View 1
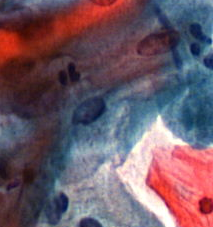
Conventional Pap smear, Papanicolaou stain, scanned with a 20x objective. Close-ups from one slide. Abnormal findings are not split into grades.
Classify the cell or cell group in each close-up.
Classified as normal cells (NILM).
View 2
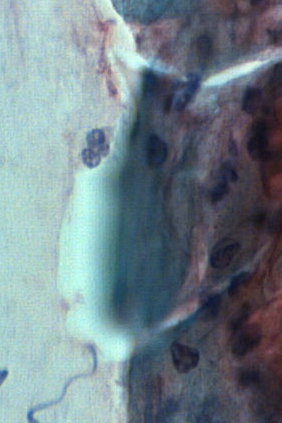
Normal cells (NILM).
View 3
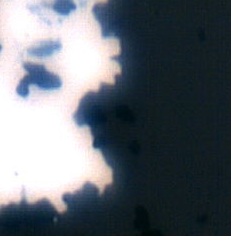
Interpretation: not interpretable.
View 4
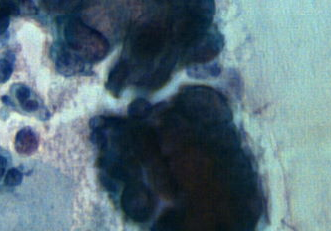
Classified as abnormal cells (epithelial cell abnormality).
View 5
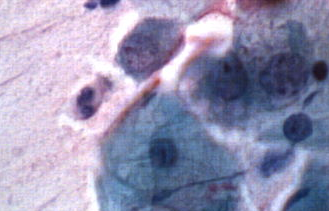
Normal cells (NILM).
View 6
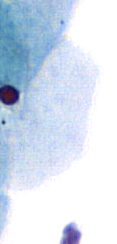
Interpretation: not interpretable.
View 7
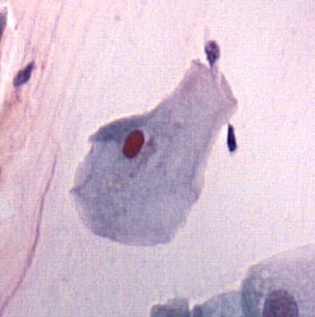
Normal cells (NILM).
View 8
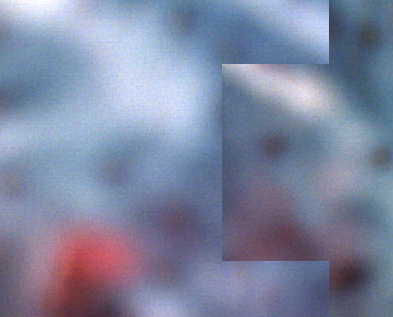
Read as not interpretable.